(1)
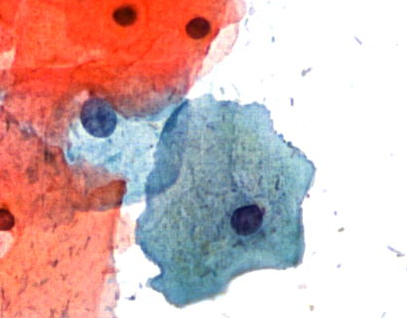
Papanicolaou-stained cervical smear.
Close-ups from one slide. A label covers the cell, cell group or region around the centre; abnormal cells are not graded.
No epithelial abnormality (NILM).
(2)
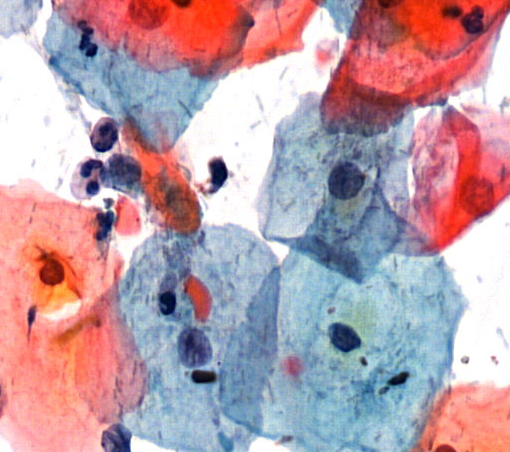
Interpretation: no epithelial abnormality (NILM).
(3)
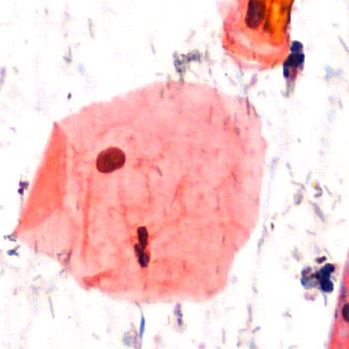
Classified as no epithelial abnormality (NILM).
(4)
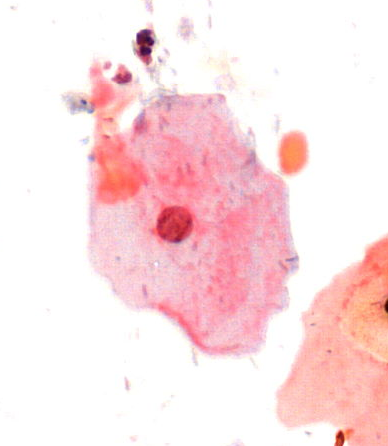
Read as no epithelial abnormality (NILM).
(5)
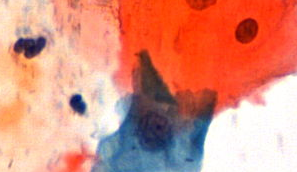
Classified as no epithelial abnormality (NILM).
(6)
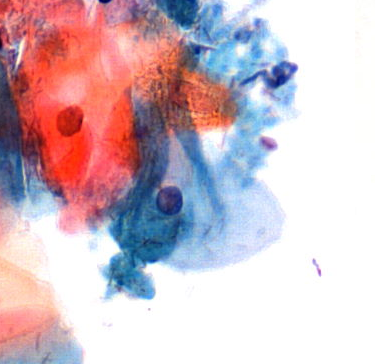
No epithelial abnormality (NILM).